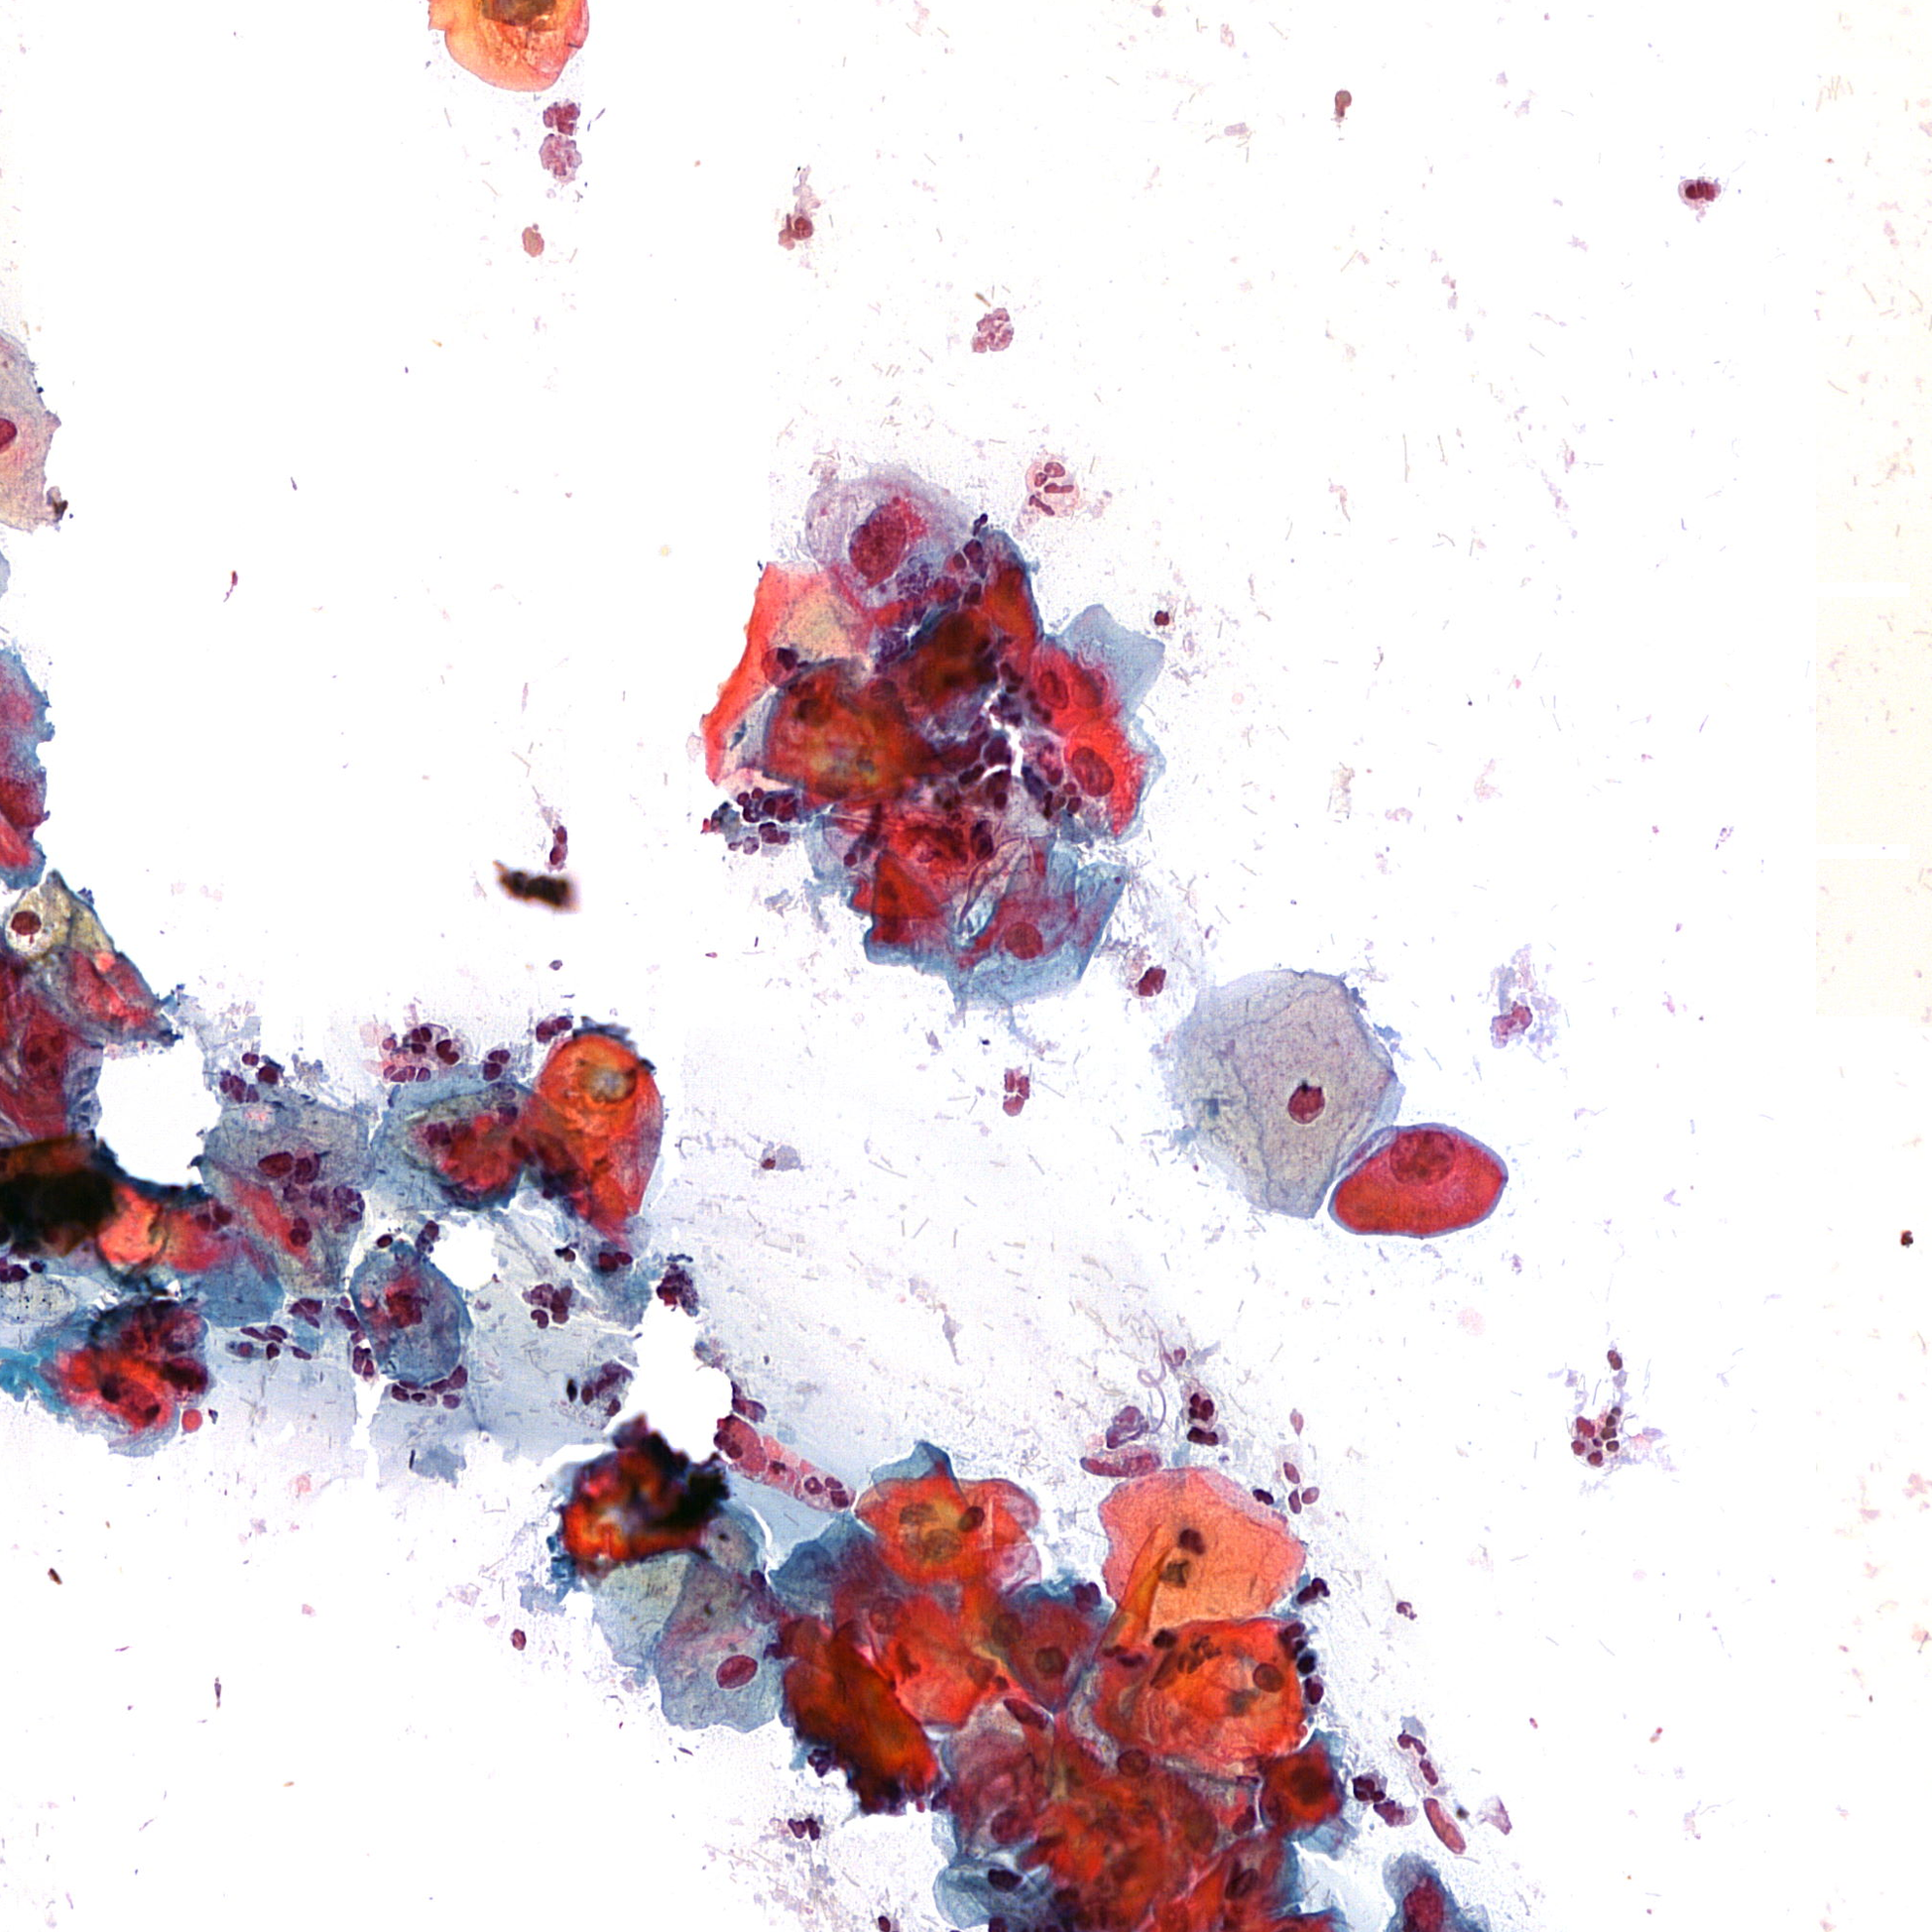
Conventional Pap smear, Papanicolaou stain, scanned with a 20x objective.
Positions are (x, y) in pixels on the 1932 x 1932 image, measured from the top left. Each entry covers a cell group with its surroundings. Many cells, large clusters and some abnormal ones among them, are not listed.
Epithelial cell abnormality at (915, 554)
Normal, NILM at (494, 1348)
Normal, NILM at (712, 1619)